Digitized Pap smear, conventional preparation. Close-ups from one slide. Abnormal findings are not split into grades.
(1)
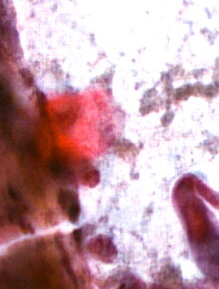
Read as unsuitable for assessment.
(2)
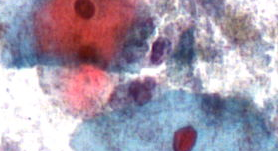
Interpretation: unsuitable for assessment.
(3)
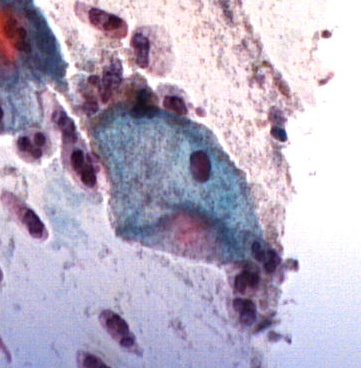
Read as negative for intraepithelial lesion or malignancy (NILM).
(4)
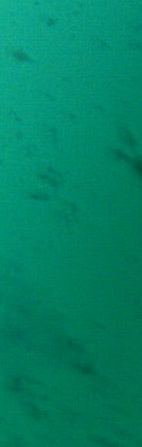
Read as unsuitable for assessment.
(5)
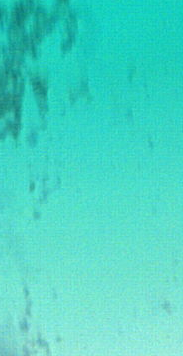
Interpretation: unsuitable for assessment.
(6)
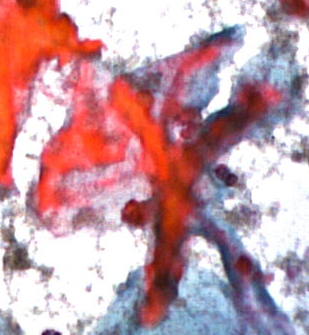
Unsuitable for assessment.